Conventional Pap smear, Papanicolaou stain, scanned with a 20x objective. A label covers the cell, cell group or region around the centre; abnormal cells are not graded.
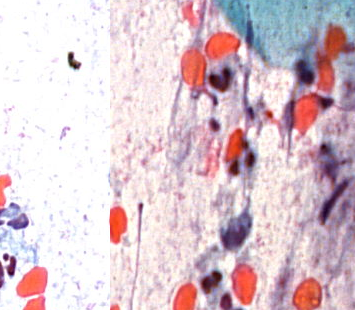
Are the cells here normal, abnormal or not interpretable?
Not suitable for evaluation.